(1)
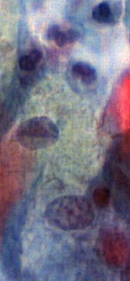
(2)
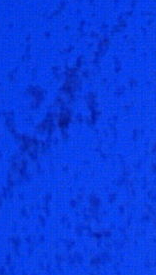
Cervical cytology (conventional smear), Papanicolaou stain.
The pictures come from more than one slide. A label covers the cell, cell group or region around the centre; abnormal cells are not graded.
Image 1: normal, NILM
Image 2: unsuitable for assessment